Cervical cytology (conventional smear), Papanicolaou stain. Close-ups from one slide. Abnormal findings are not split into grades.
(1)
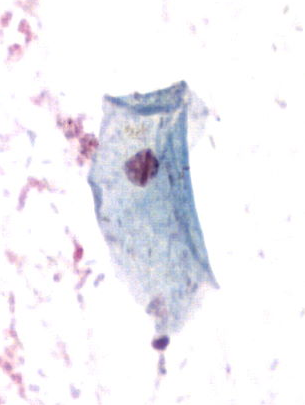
Seen here: normal cells (NILM).
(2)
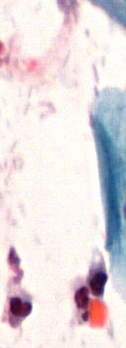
Seen here: not interpretable.
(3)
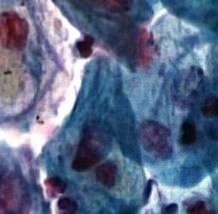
Abnormal epithelial cells.